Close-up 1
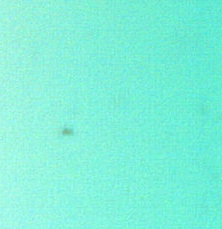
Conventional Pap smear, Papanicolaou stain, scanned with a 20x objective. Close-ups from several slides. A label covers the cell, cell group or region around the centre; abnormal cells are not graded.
Classified as not interpretable.
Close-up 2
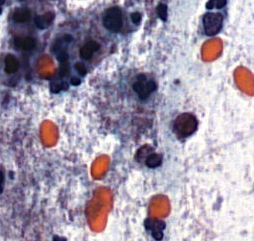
Read as not interpretable.
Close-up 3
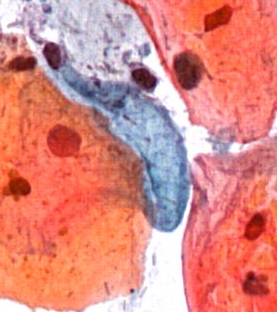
Seen here: negative for intraepithelial lesion or malignancy (NILM).
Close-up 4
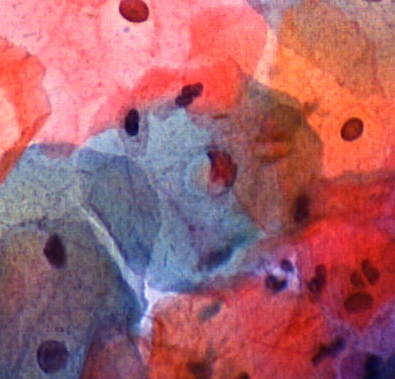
Classified as negative for intraepithelial lesion or malignancy (NILM).
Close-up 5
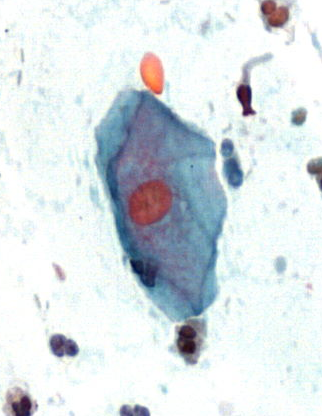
Classified as negative for intraepithelial lesion or malignancy (NILM).
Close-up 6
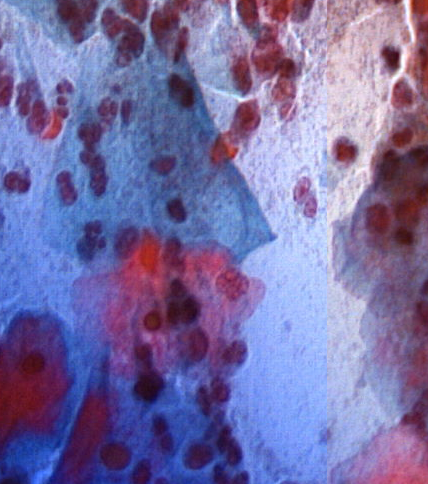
Read as negative for intraepithelial lesion or malignancy (NILM).